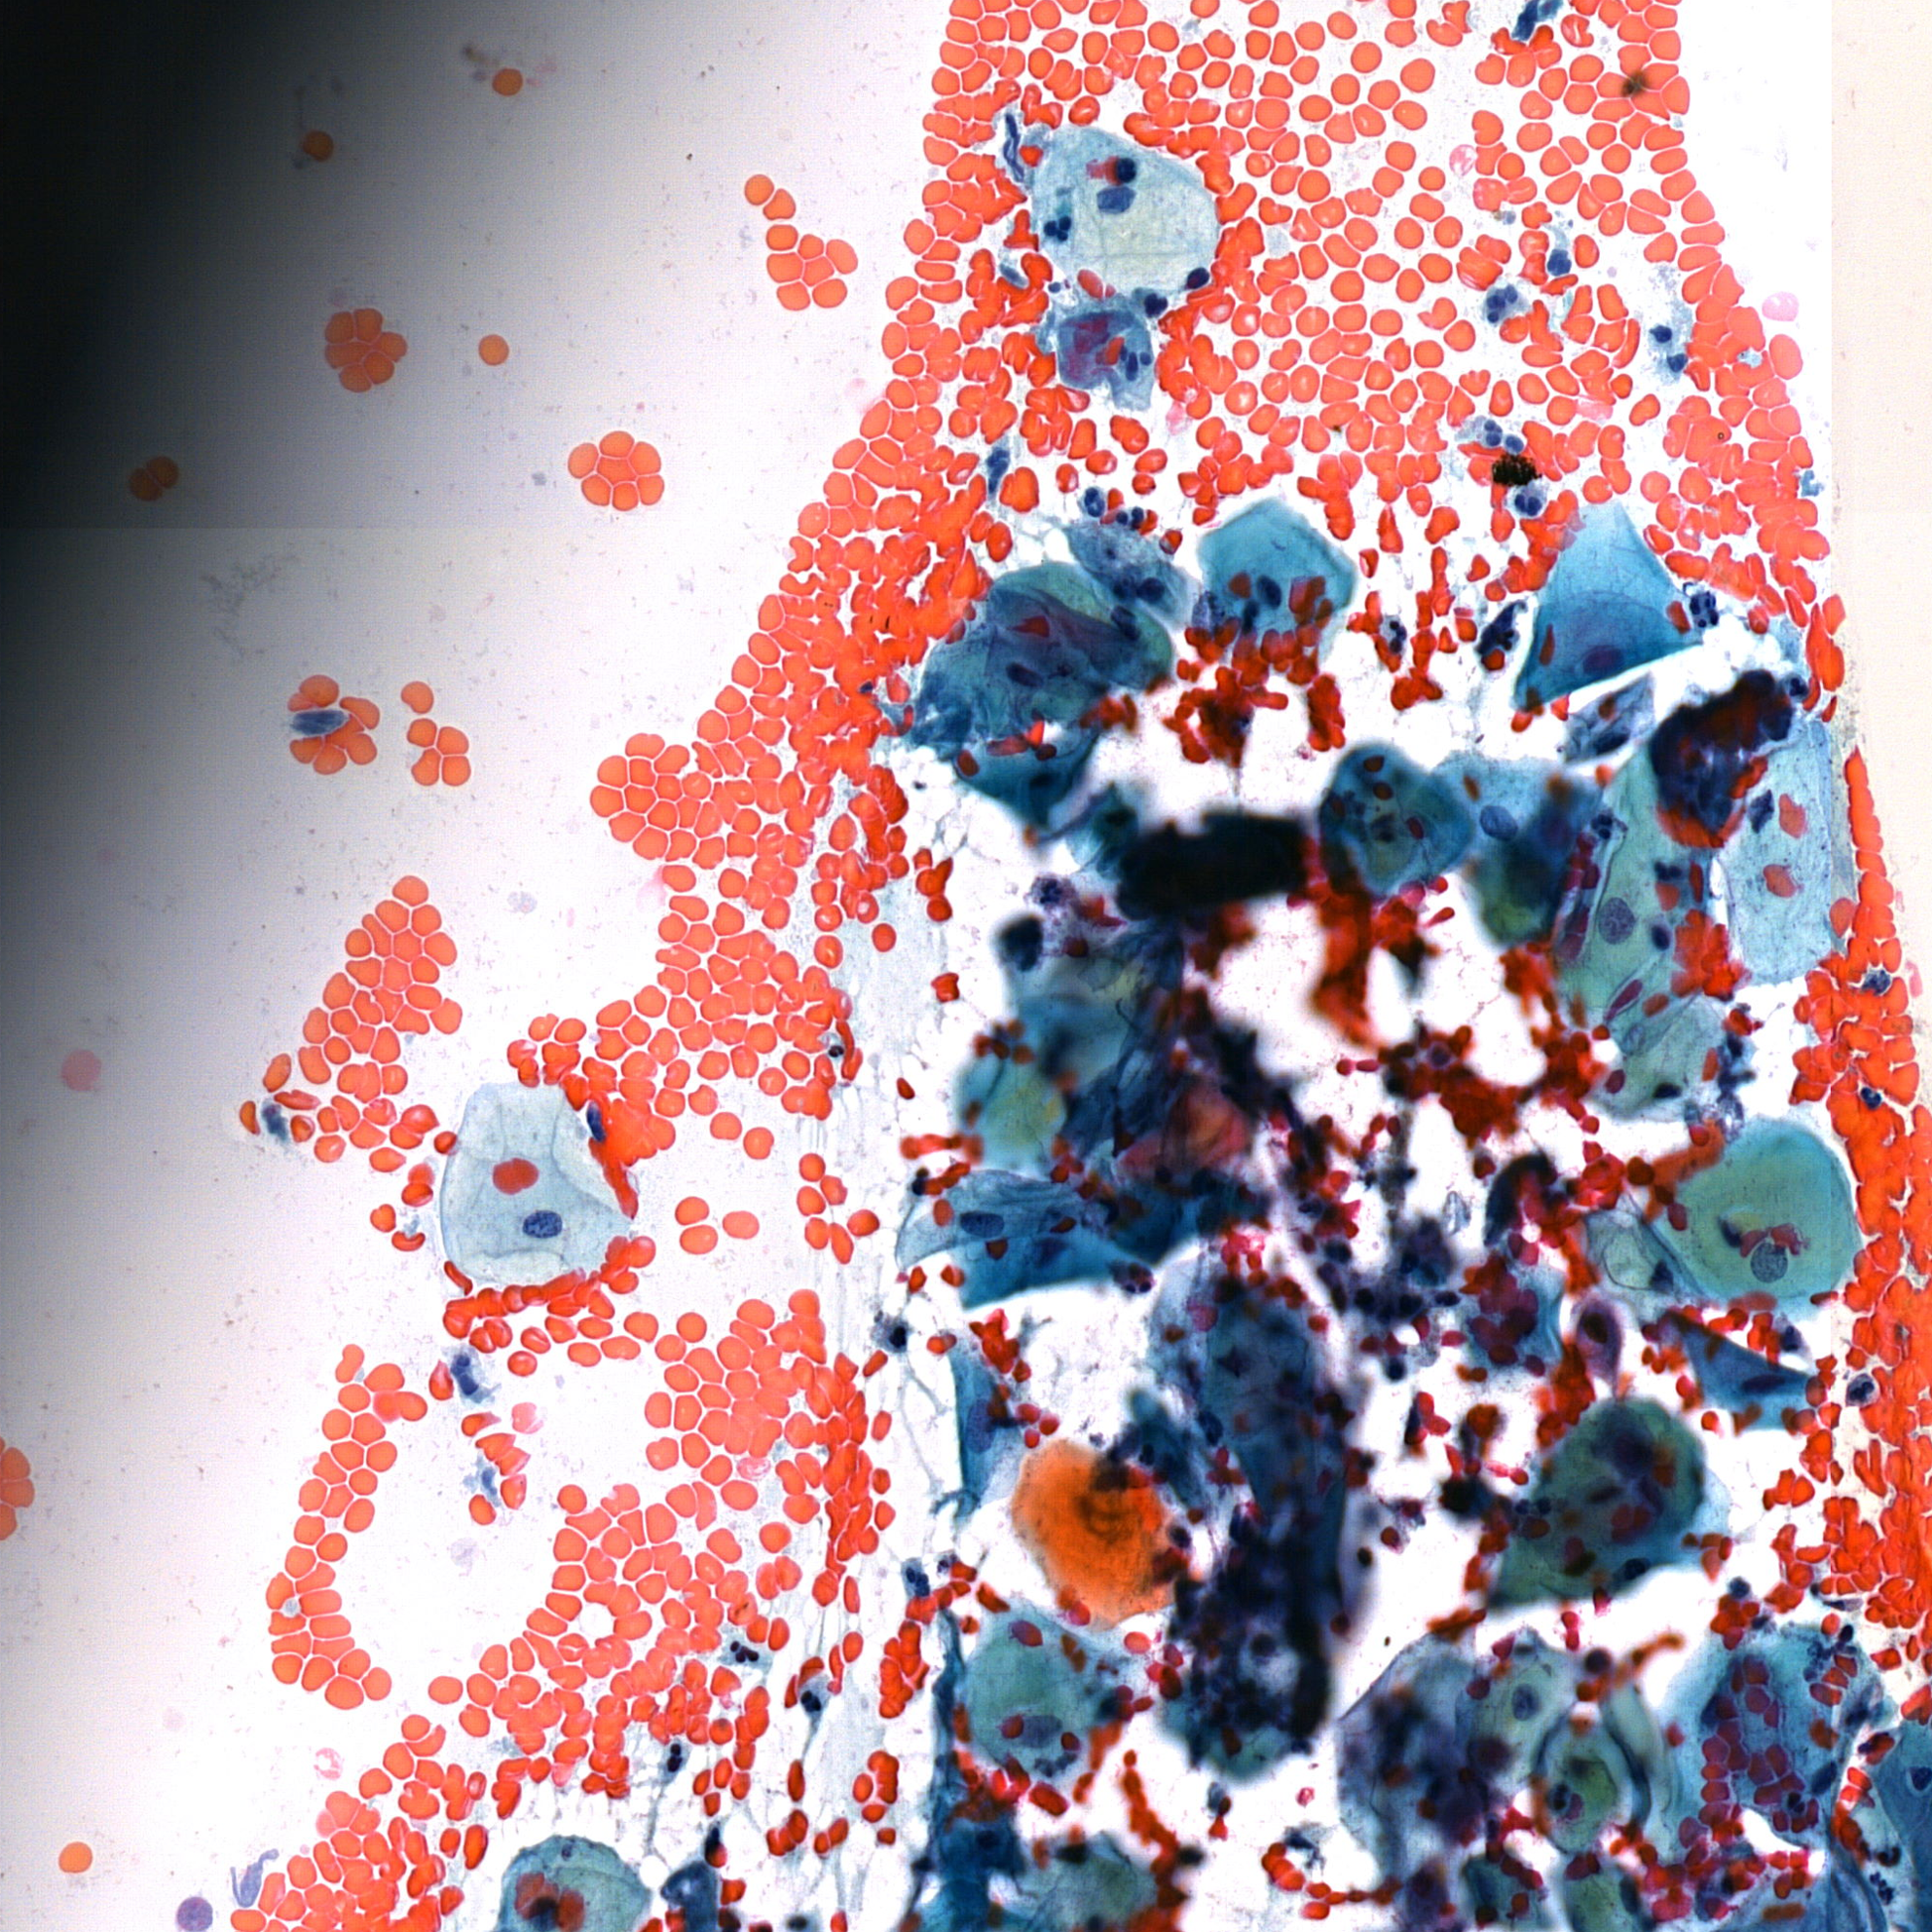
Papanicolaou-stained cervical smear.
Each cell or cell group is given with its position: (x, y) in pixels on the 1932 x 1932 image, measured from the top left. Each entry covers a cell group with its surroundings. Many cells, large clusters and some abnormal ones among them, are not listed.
- (1603, 606): no epithelial abnormality (NILM)
- (983, 1391): no epithelial abnormality (NILM)